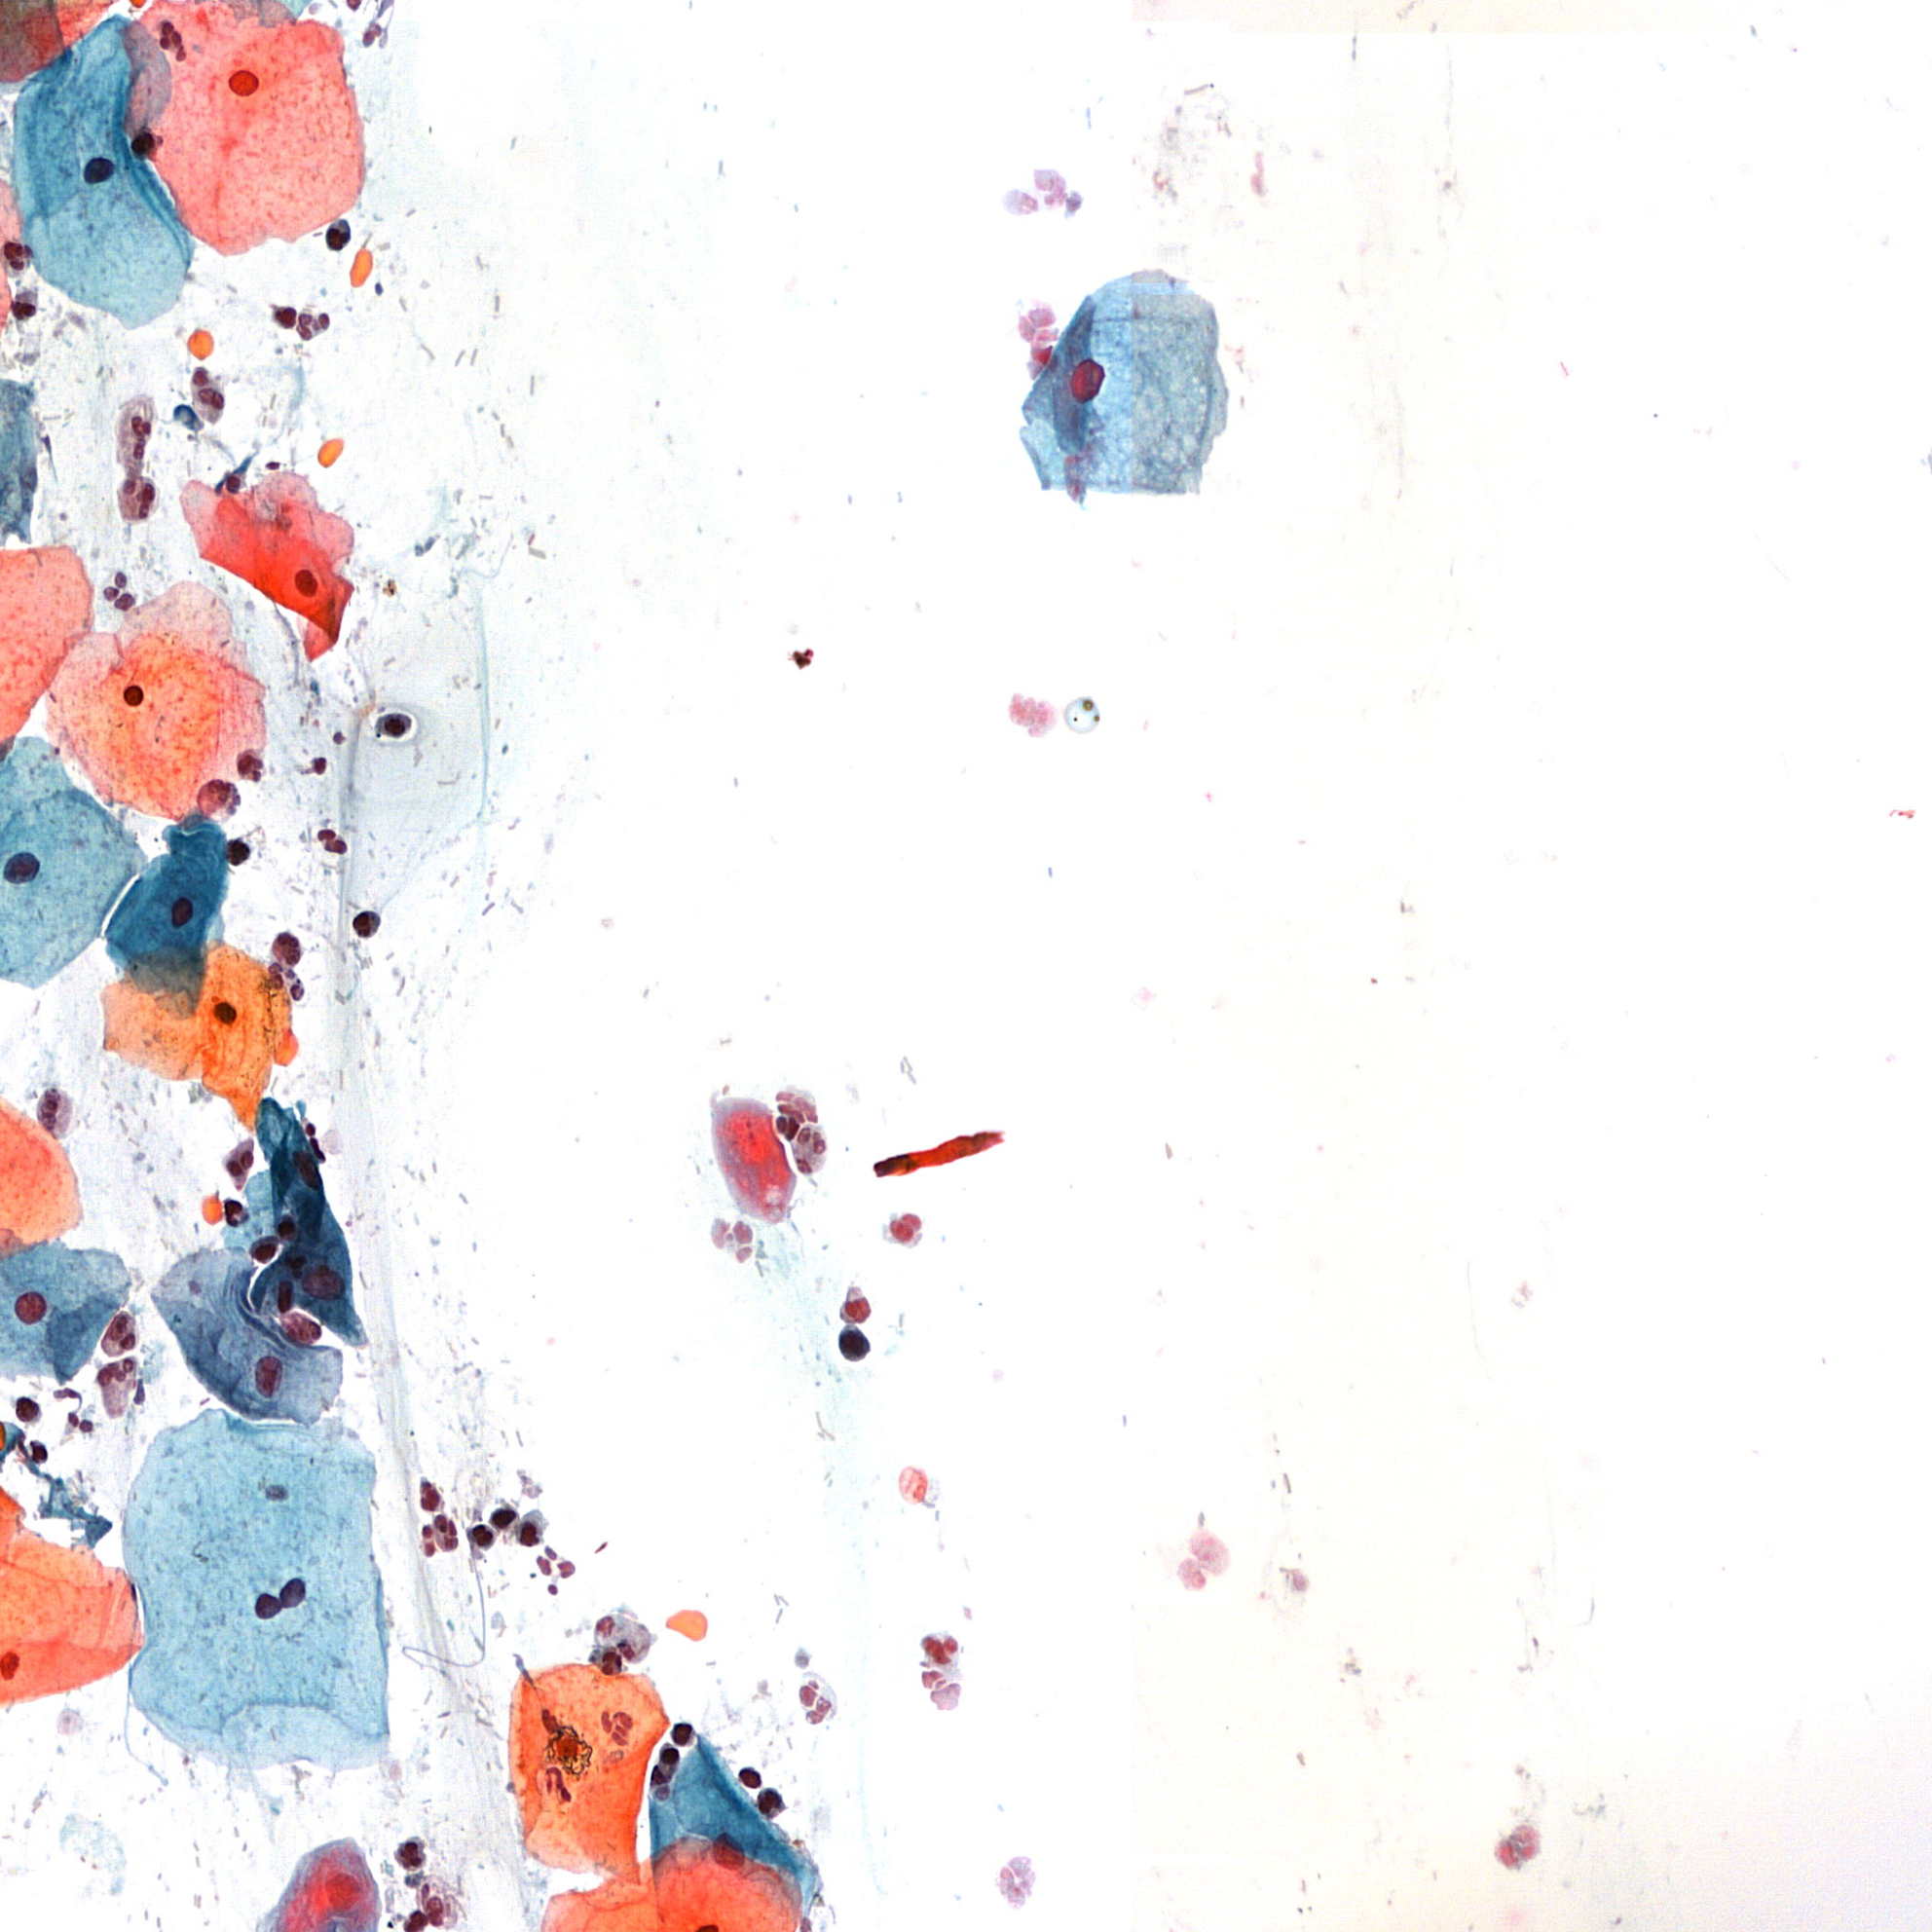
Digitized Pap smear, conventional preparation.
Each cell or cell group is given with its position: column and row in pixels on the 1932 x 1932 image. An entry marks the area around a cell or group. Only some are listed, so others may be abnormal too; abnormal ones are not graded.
Negative for intraepithelial lesion or malignancy (NILM): column 120, row 204; column 1125, row 385; column 62, row 1305; column 259, row 1477; column 734, row 1824